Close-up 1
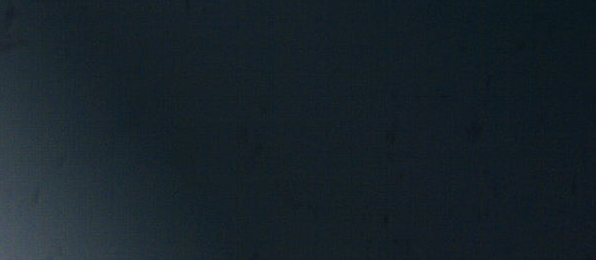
Digitized Pap smear, conventional preparation.
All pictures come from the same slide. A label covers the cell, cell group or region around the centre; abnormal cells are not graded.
Not interpretable.
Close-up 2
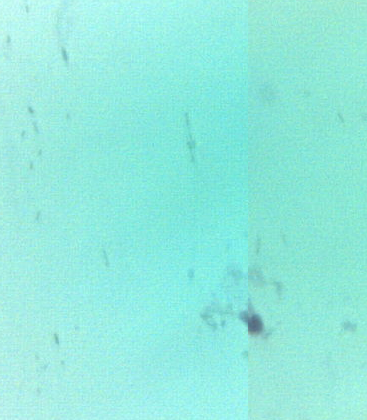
Read as not interpretable.